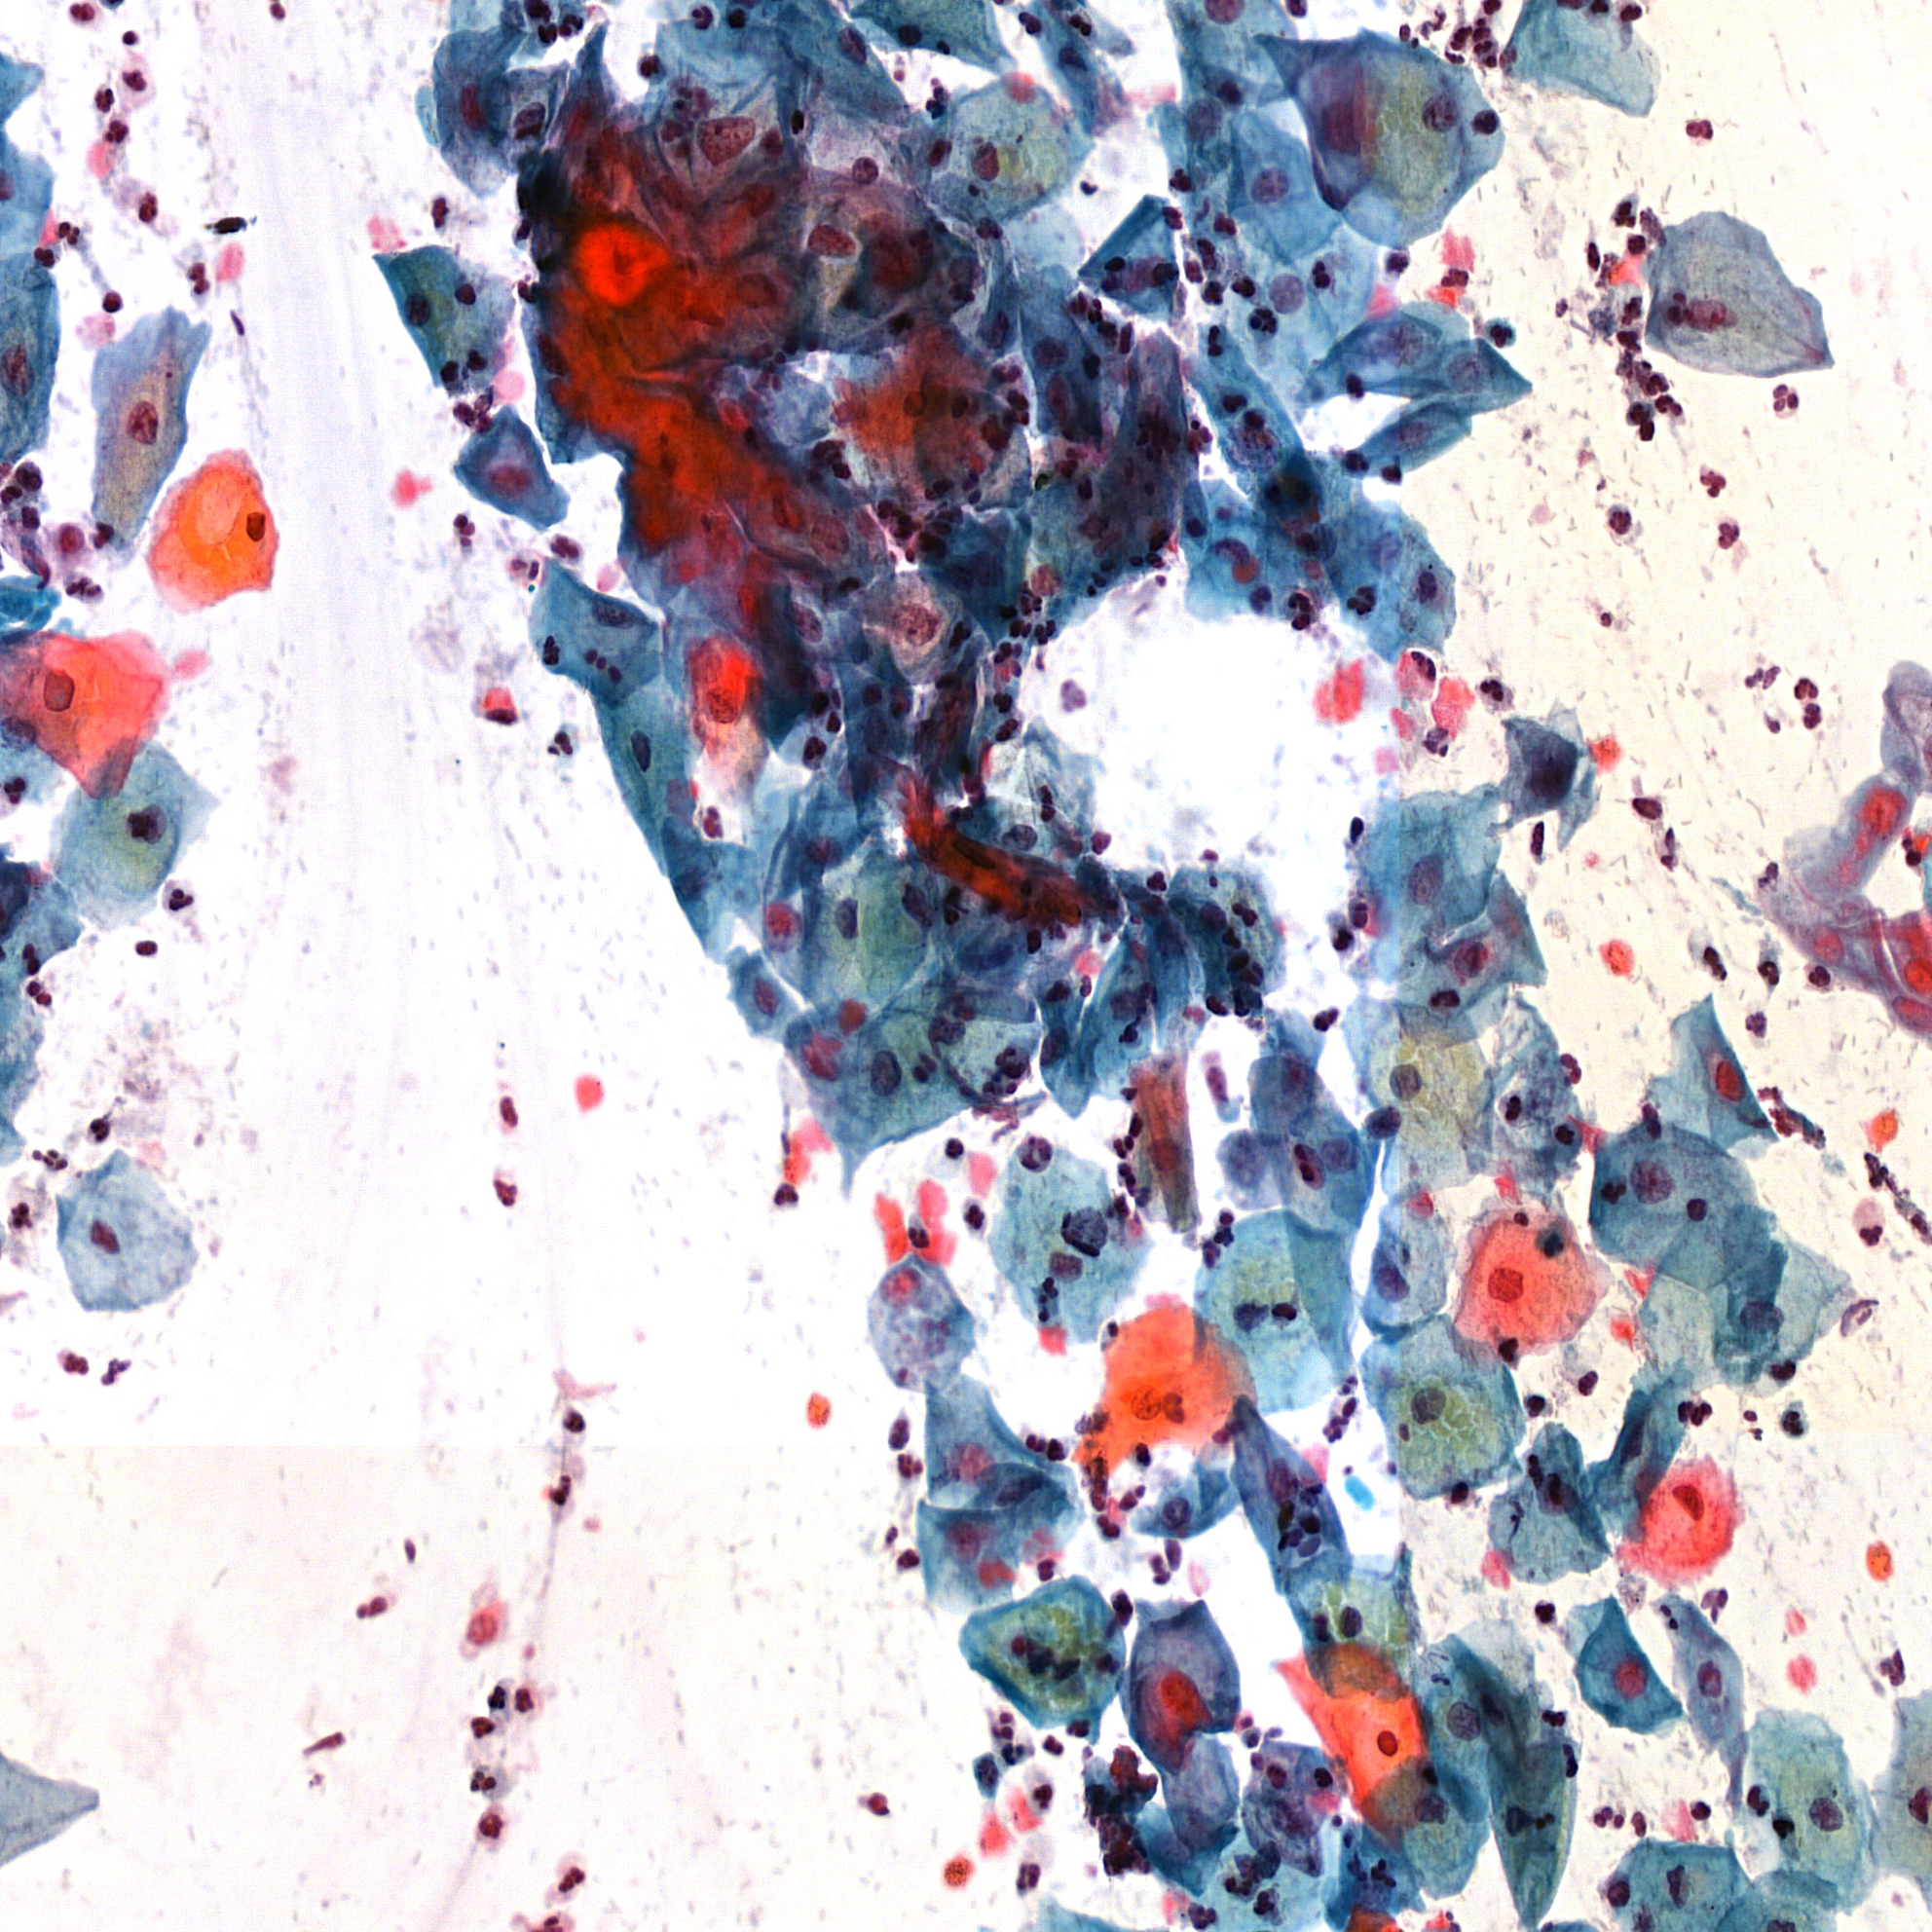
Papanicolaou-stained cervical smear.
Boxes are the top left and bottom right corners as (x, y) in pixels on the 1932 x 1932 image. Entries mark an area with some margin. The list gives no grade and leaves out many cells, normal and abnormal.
Epithelial cell abnormality: (582, 0), (933, 230)
No epithelial abnormality (NILM): (784, 0), (1087, 143); (334, 0), (686, 269); (837, 0), (1165, 312); (295, 156), (601, 477); (0, 226), (296, 622); (1257, 700), (1631, 1141); (1401, 1327), (1768, 1668)
Not suitable for evaluation: (0, 0), (153, 559)